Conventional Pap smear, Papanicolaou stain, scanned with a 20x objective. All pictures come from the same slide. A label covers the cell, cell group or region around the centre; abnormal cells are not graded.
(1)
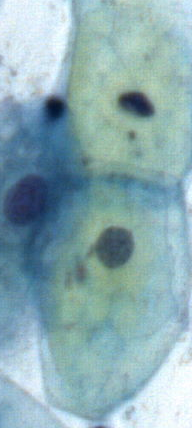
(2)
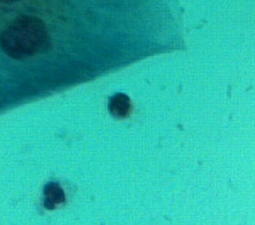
{"image_1": "normal cells (NILM)", "image_2": "normal cells (NILM)"}